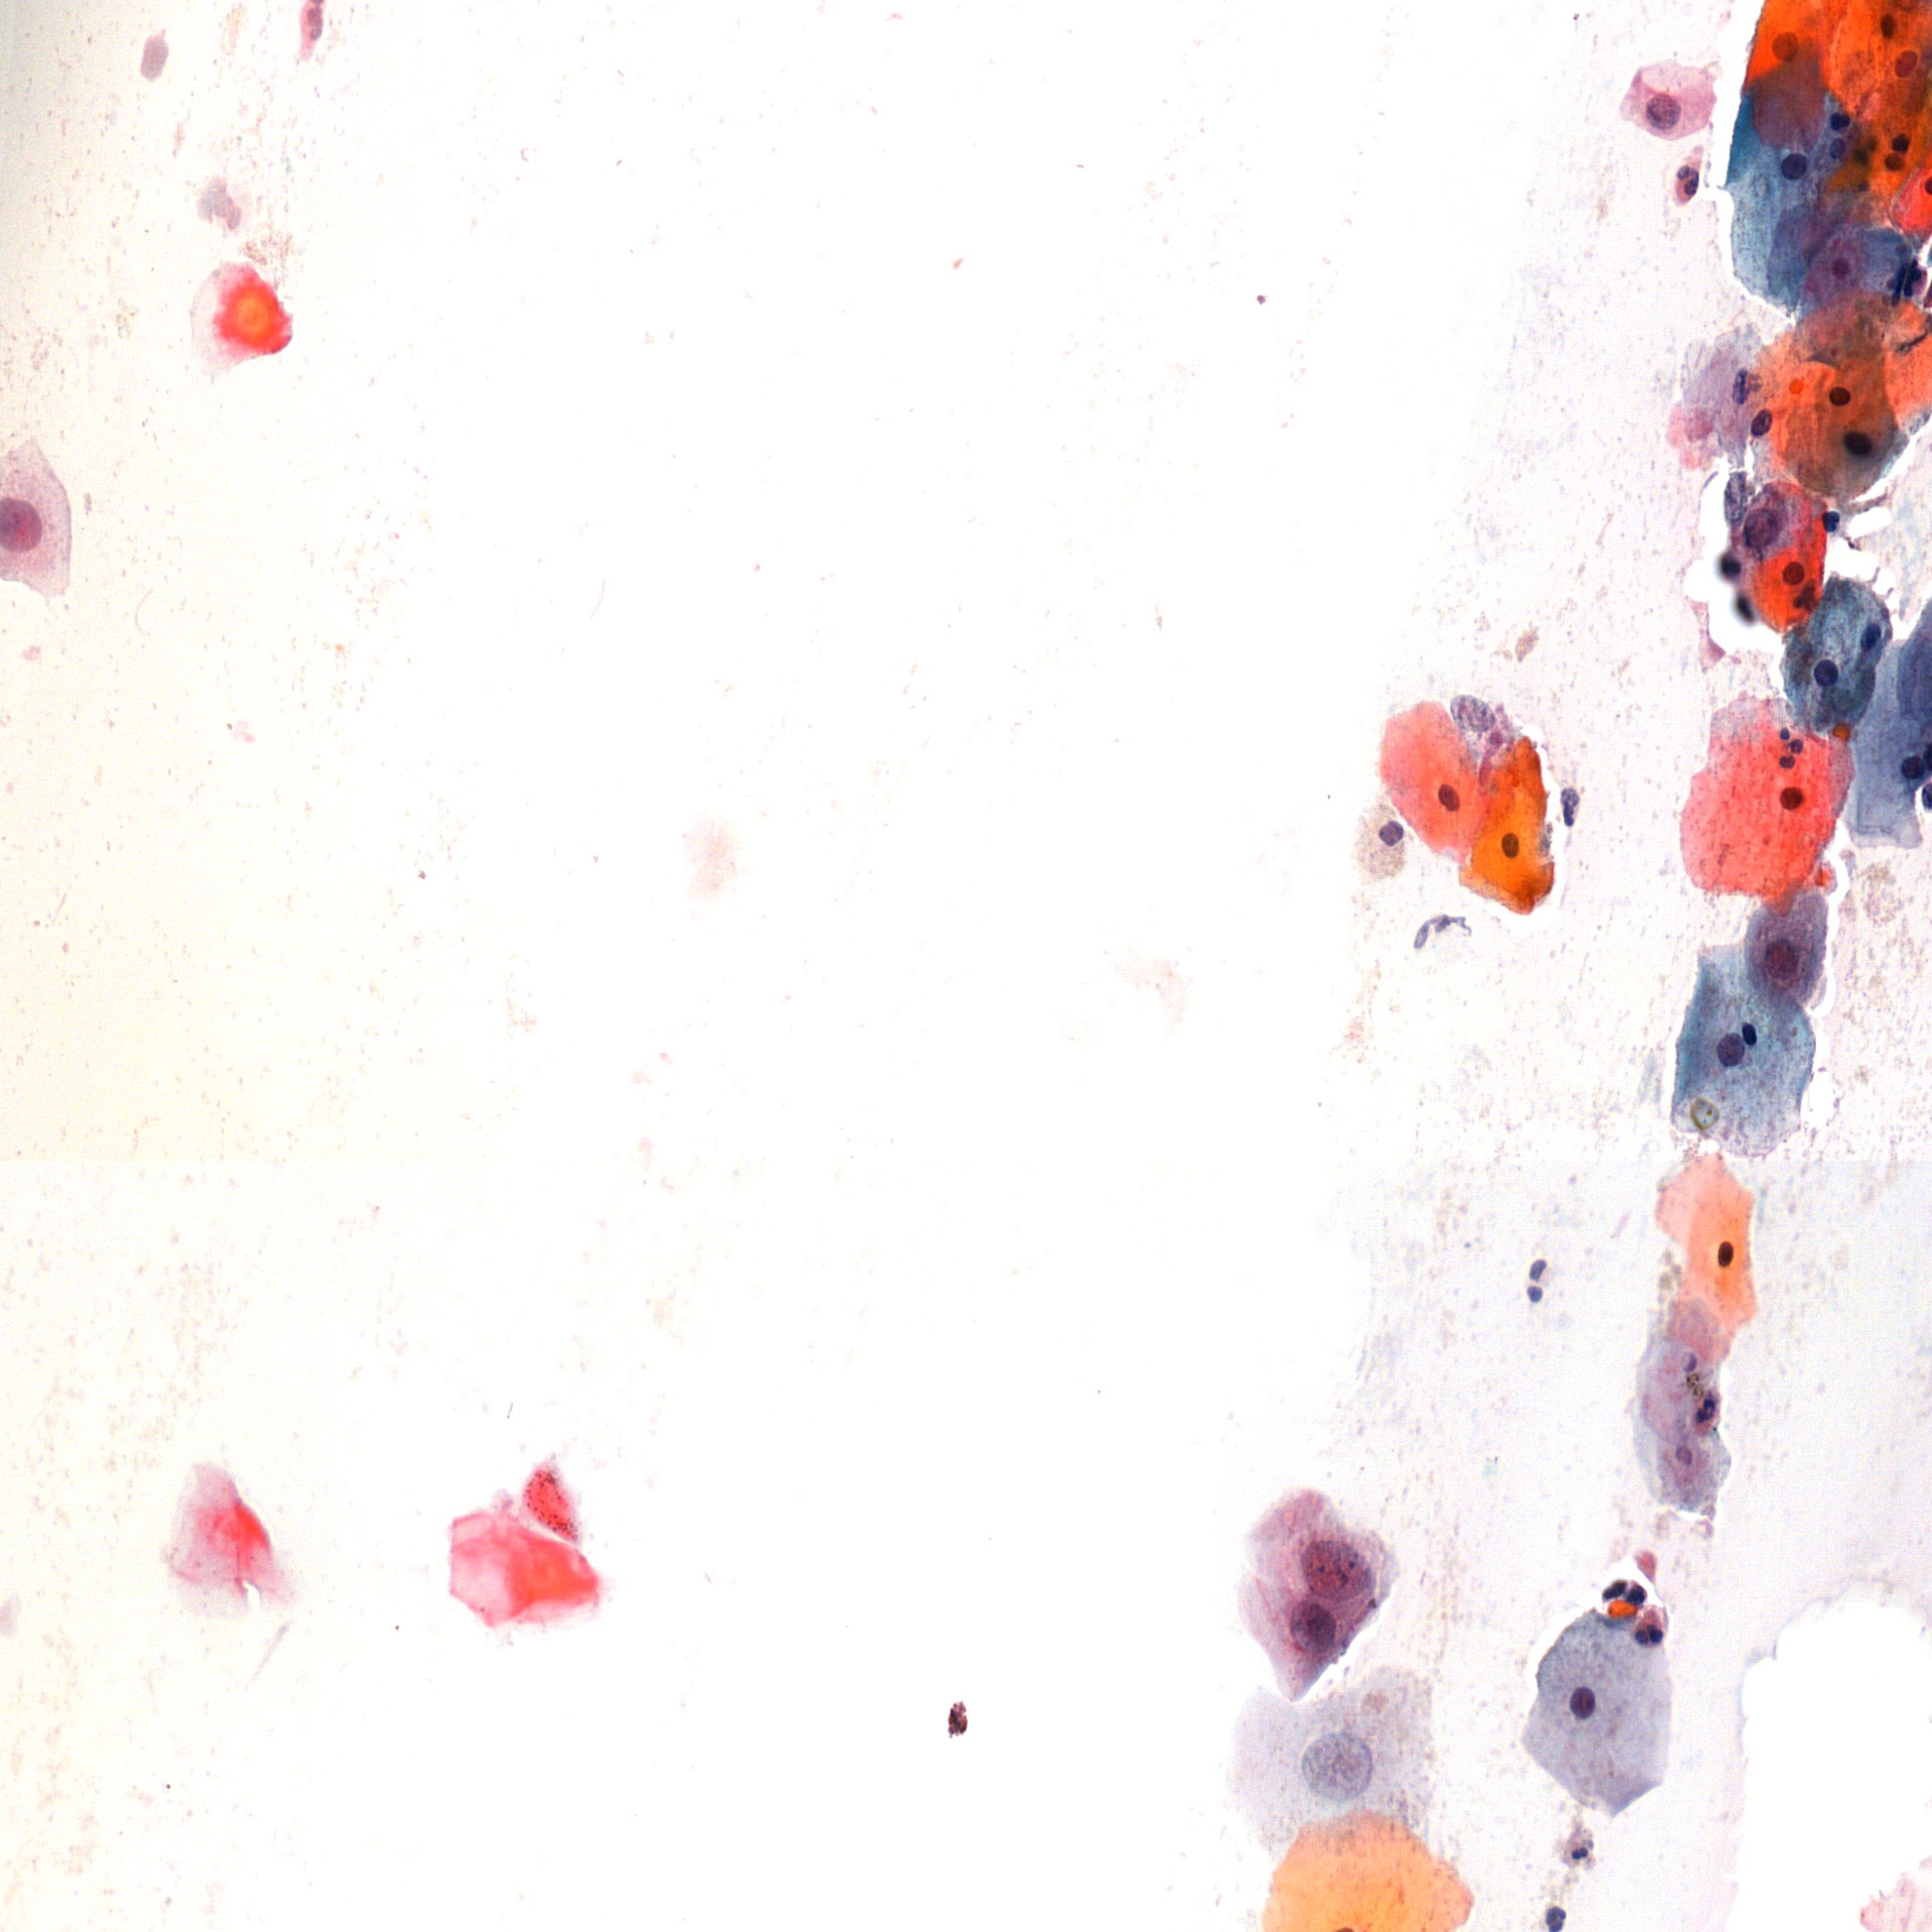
Papanicolaou-stained cervical smear.
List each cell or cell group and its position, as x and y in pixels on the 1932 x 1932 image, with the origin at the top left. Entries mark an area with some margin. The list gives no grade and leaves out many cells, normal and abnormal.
Normal cells (NILM) at x=1477, y=807
Abnormal cells (epithelial cell abnormality) at x=1741, y=1046
Abnormal cells (epithelial cell abnormality) at x=1319, y=1575
Normal cells (NILM) at x=1604, y=1695
Abnormal cells (epithelial cell abnormality) at x=1357, y=1886